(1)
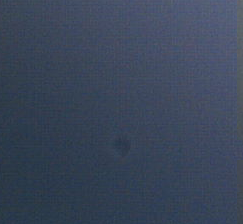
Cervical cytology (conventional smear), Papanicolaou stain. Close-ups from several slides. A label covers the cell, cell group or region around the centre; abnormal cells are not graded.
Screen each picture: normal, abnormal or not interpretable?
Classified as not suitable for evaluation.
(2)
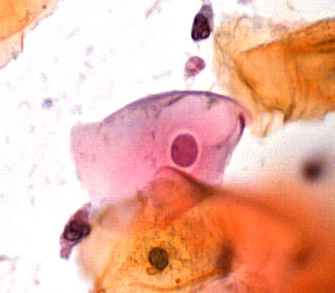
Seen here: no epithelial abnormality (NILM).
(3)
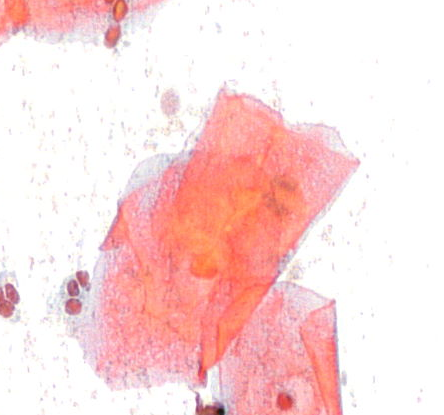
Seen here: no epithelial abnormality (NILM).